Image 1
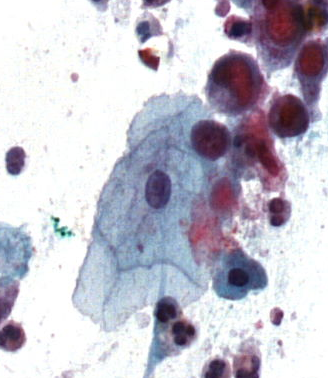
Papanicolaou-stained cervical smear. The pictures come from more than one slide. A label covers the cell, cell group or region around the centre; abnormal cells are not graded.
{"screening_result": "abnormal cells (epithelial cell abnormality)"}
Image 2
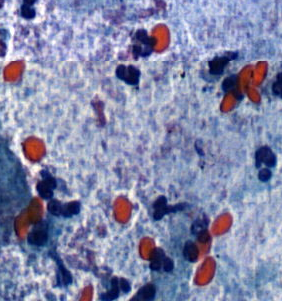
{"screening_result": "not interpretable"}